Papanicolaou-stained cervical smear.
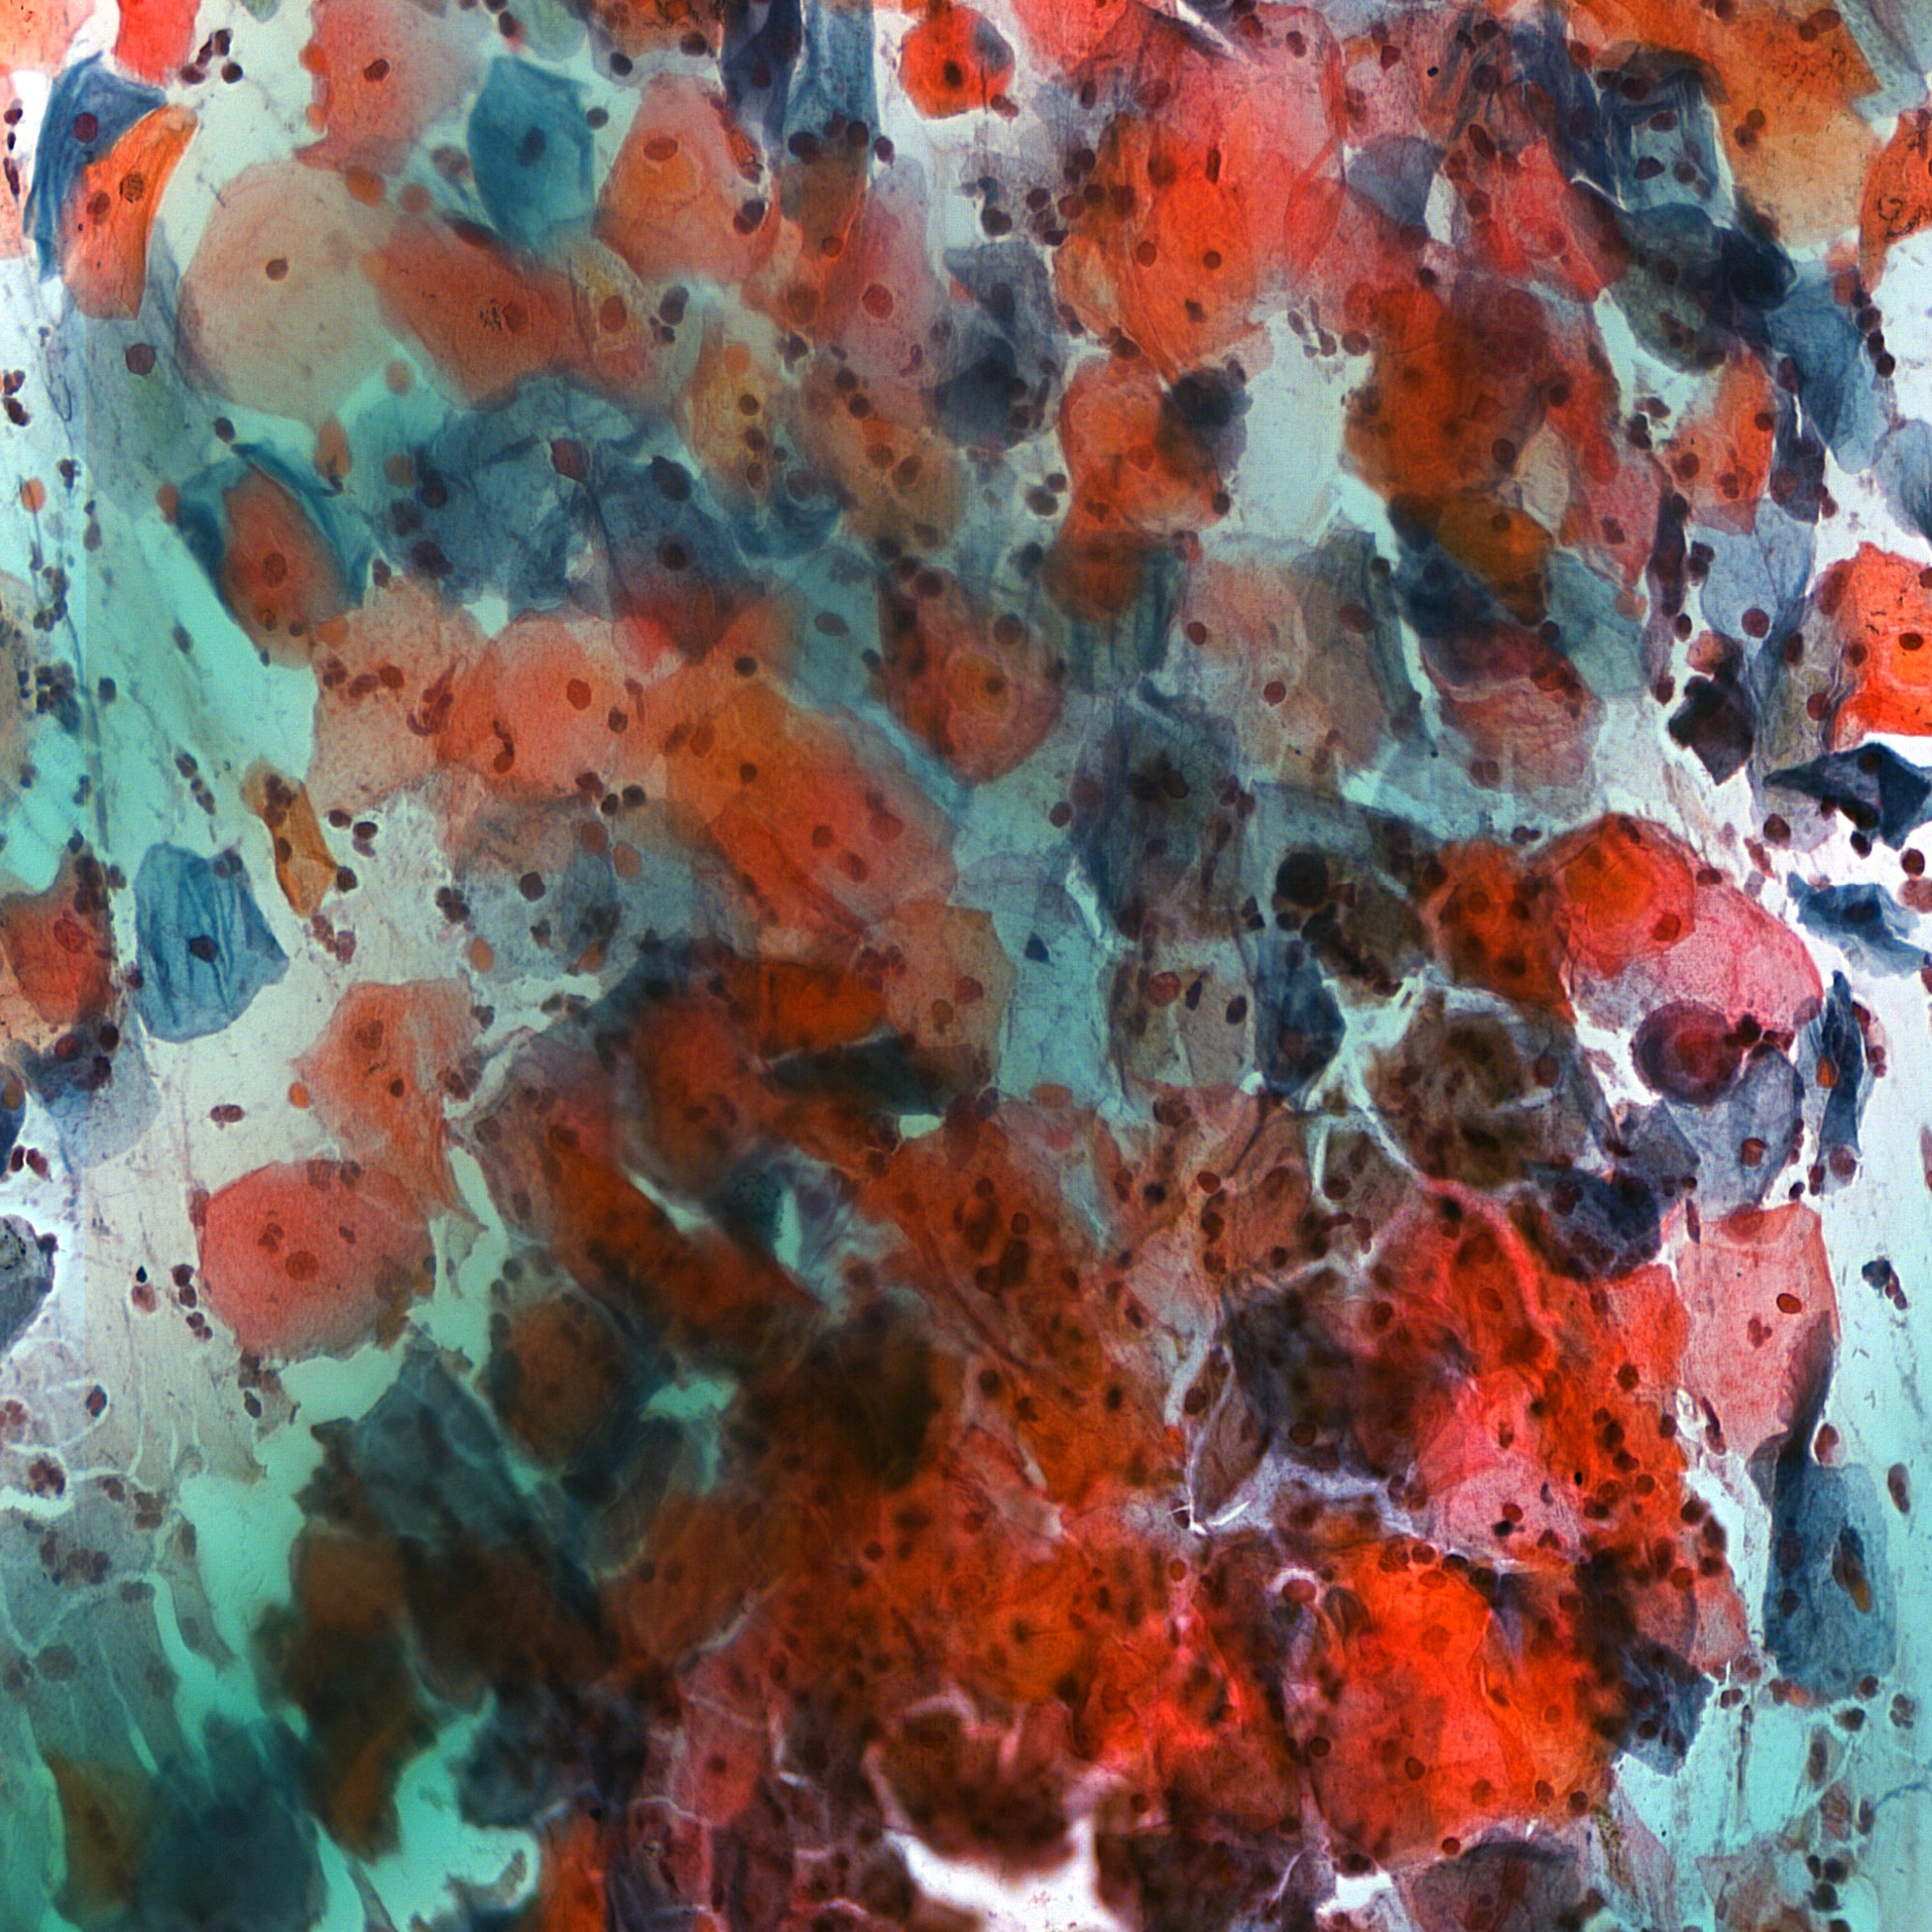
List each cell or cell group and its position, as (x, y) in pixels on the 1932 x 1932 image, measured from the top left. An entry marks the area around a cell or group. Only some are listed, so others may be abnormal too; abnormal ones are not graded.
No epithelial abnormality (NILM) at (75, 166)
No epithelial abnormality (NILM) at (106, 338)
No epithelial abnormality (NILM) at (206, 934)
No epithelial abnormality (NILM) at (1762, 1337)